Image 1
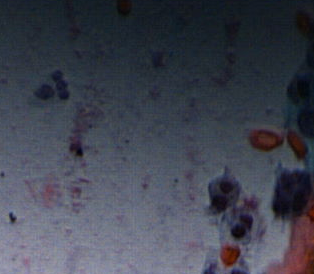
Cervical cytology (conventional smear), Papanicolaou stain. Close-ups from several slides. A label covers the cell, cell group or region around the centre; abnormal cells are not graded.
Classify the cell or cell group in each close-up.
Interpretation: unsuitable for assessment.
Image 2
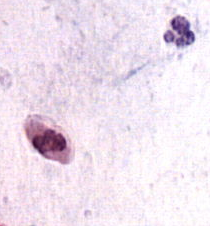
Seen here: normal cells (NILM).
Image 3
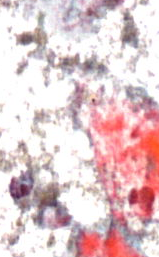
Interpretation: unsuitable for assessment.
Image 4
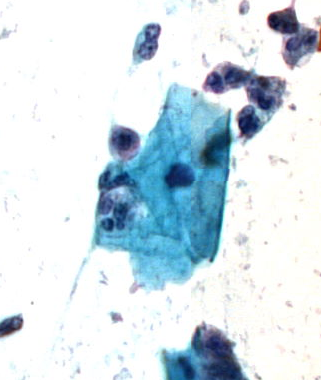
Classified as normal cells (NILM).